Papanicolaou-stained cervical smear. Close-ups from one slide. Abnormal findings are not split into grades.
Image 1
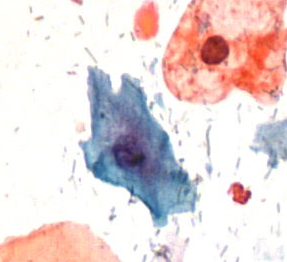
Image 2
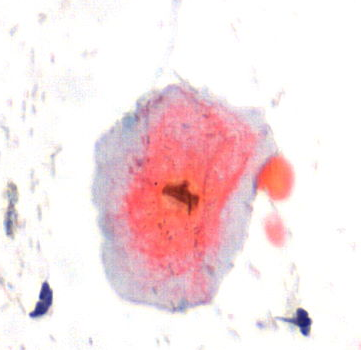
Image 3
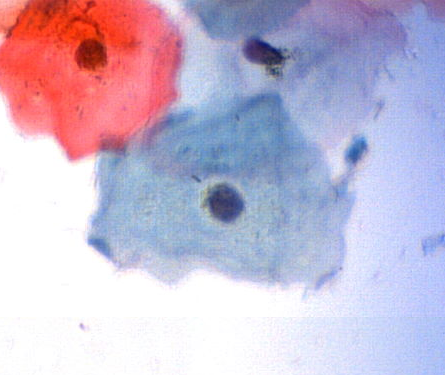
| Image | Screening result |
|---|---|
| 1 | no epithelial abnormality (NILM) |
| 2 | no epithelial abnormality (NILM) |
| 3 | no epithelial abnormality (NILM) |